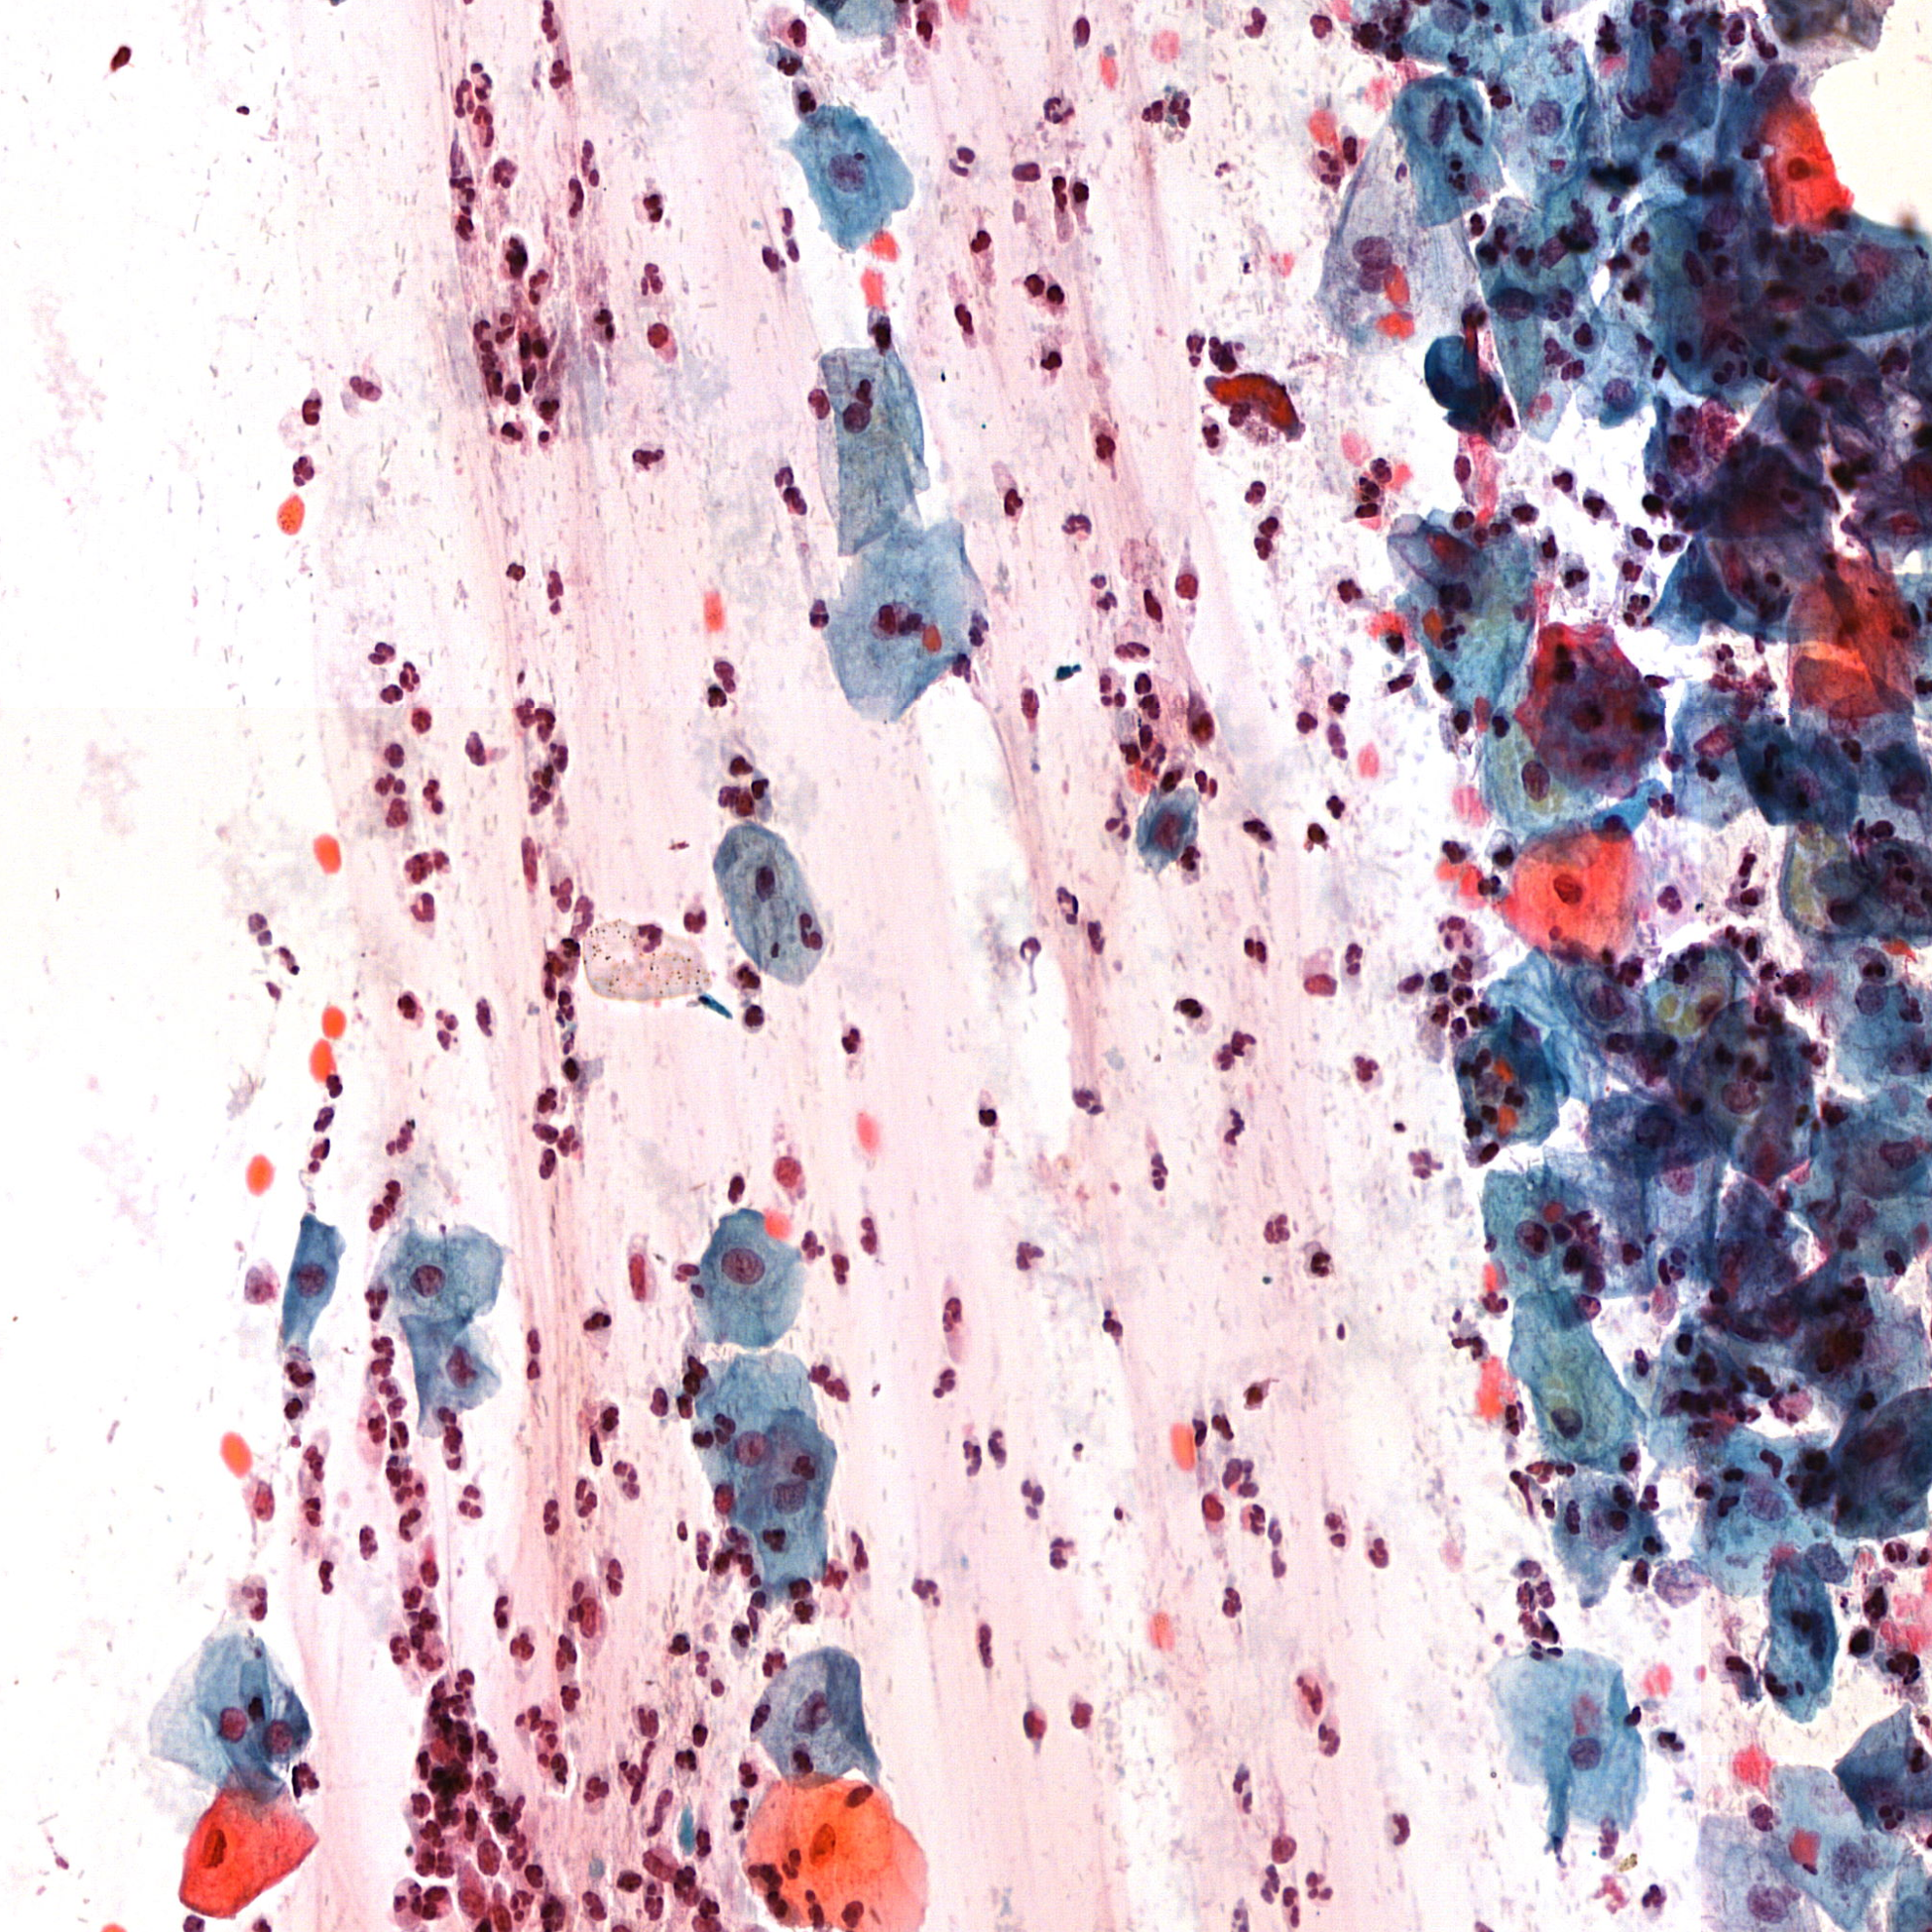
Conventional Pap smear, Papanicolaou stain, scanned with a 20x objective.
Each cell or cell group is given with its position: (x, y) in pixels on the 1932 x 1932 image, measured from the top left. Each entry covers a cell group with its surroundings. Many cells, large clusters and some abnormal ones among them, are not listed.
Normal cells (NILM) at (1446, 130)
Normal cells (NILM) at (853, 175)
Normal cells (NILM) at (772, 903)
Normal cells (NILM) at (748, 1279)
Normal cells (NILM) at (444, 1305)
Normal cells (NILM) at (765, 1474)
Normal cells (NILM) at (814, 1722)
Normal cells (NILM) at (239, 1725)
Normal cells (NILM) at (1574, 1740)
Abnormal epithelial cells at (1773, 1804)